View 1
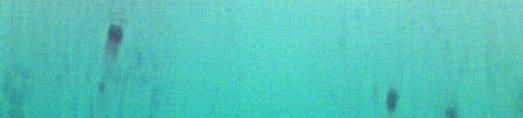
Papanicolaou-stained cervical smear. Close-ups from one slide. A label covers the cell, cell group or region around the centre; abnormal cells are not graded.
Screening result: not interpretable
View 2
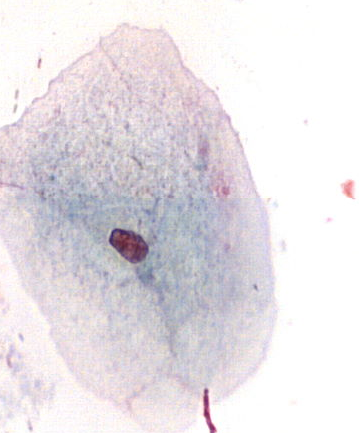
Screening result: negative for intraepithelial lesion or malignancy (NILM)
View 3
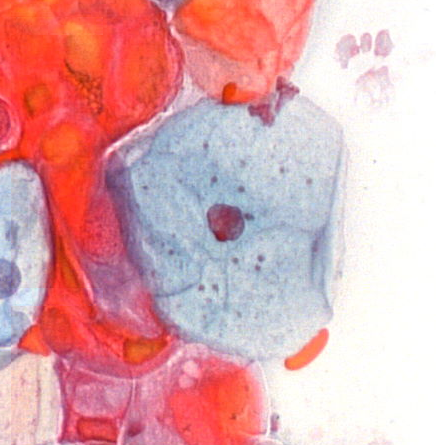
Screening result: negative for intraepithelial lesion or malignancy (NILM)